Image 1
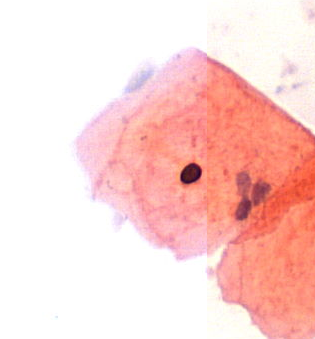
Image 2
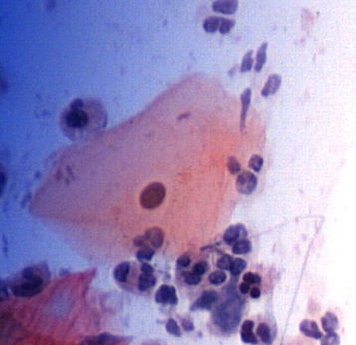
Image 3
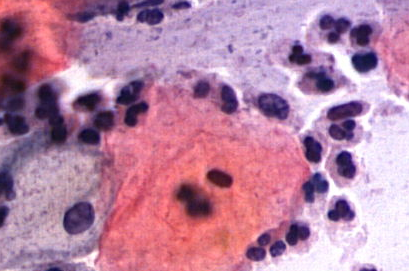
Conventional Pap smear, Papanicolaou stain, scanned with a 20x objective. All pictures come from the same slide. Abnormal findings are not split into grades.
Image 1: negative for intraepithelial lesion or malignancy (NILM)
Image 2: negative for intraepithelial lesion or malignancy (NILM)
Image 3: negative for intraepithelial lesion or malignancy (NILM)